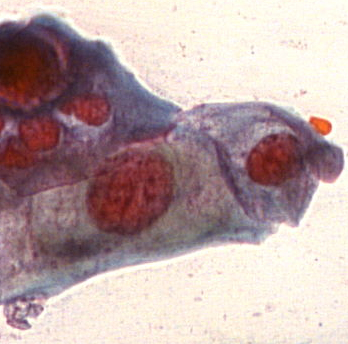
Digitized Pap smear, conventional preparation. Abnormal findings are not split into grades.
Read as epithelial cell abnormality.